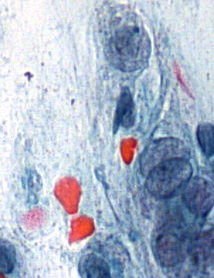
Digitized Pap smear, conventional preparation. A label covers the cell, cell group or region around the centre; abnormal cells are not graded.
Interpretation: negative for intraepithelial lesion or malignancy (NILM).